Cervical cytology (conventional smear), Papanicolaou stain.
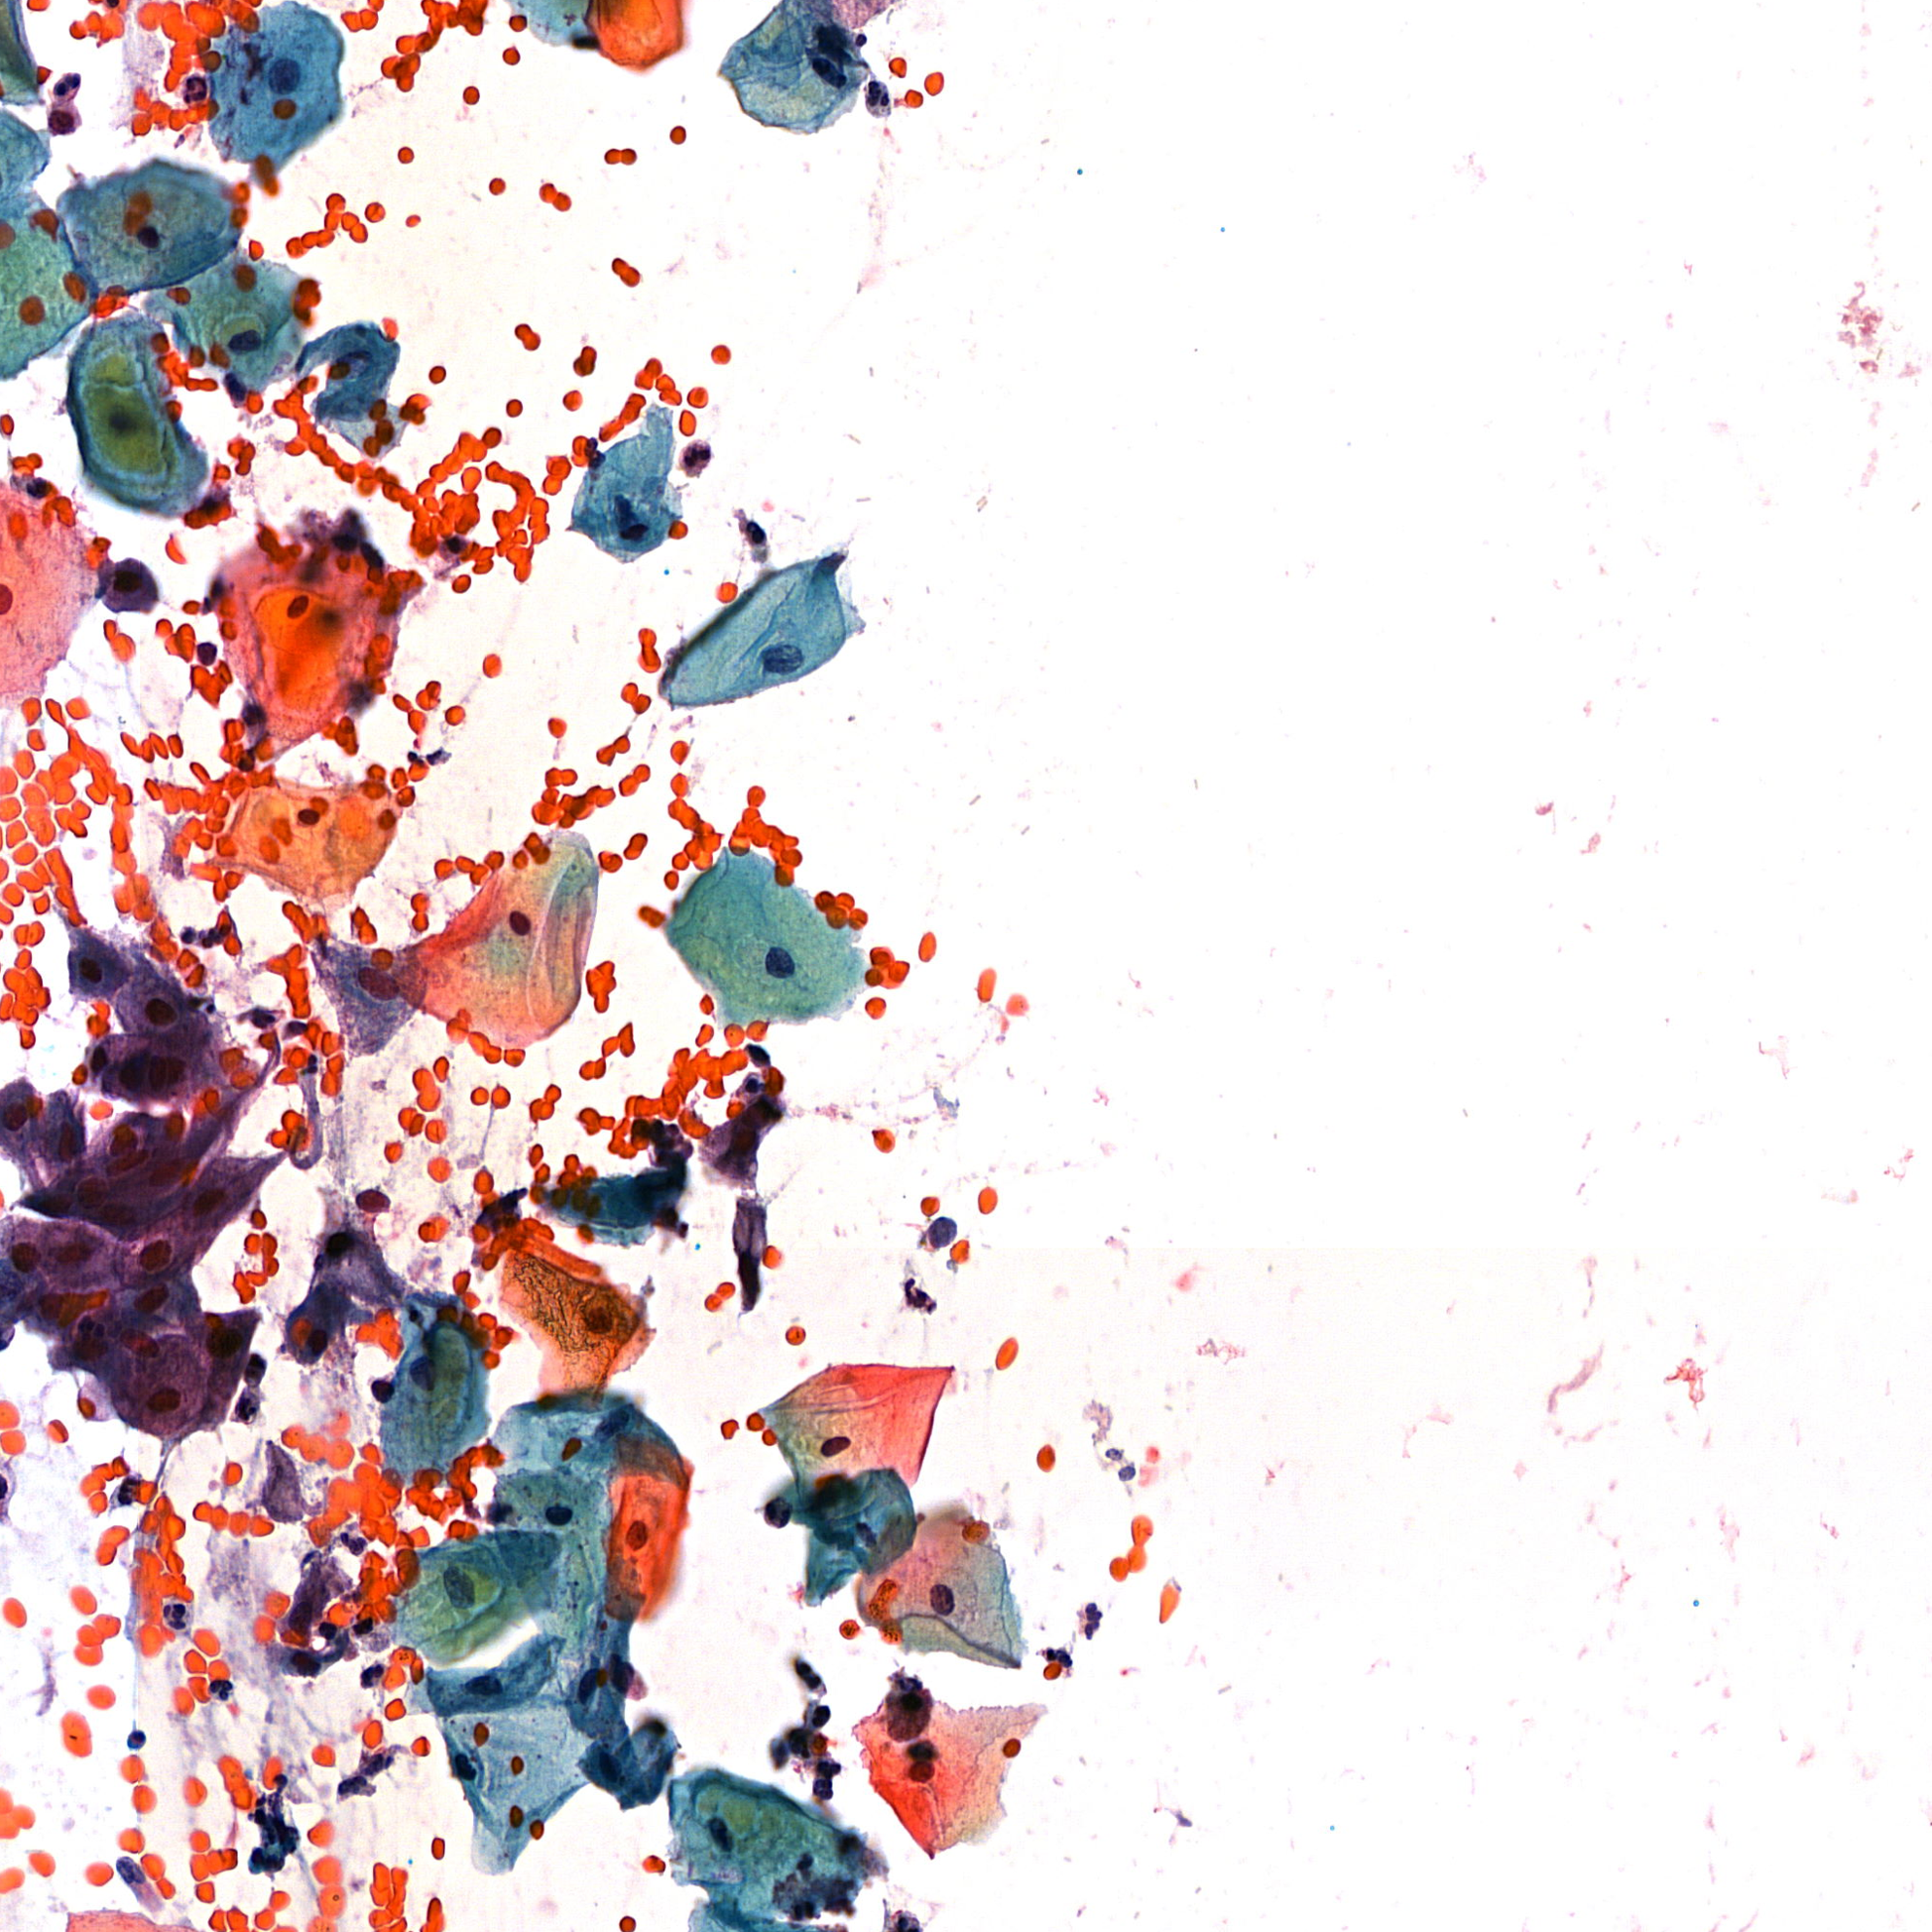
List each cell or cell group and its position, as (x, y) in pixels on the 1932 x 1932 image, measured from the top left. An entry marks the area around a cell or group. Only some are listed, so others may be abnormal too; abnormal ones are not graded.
Normal cells (NILM) at (800, 63)
Normal cells (NILM) at (252, 85)
Normal cells (NILM) at (200, 285)
Normal cells (NILM) at (334, 431)
Normal cells (NILM) at (632, 493)
Normal cells (NILM) at (757, 641)
Normal cells (NILM) at (768, 944)
Normal cells (NILM) at (910, 1508)
Normal cells (NILM) at (535, 1744)
Normal cells (NILM) at (942, 1764)
Normal cells (NILM) at (759, 1843)